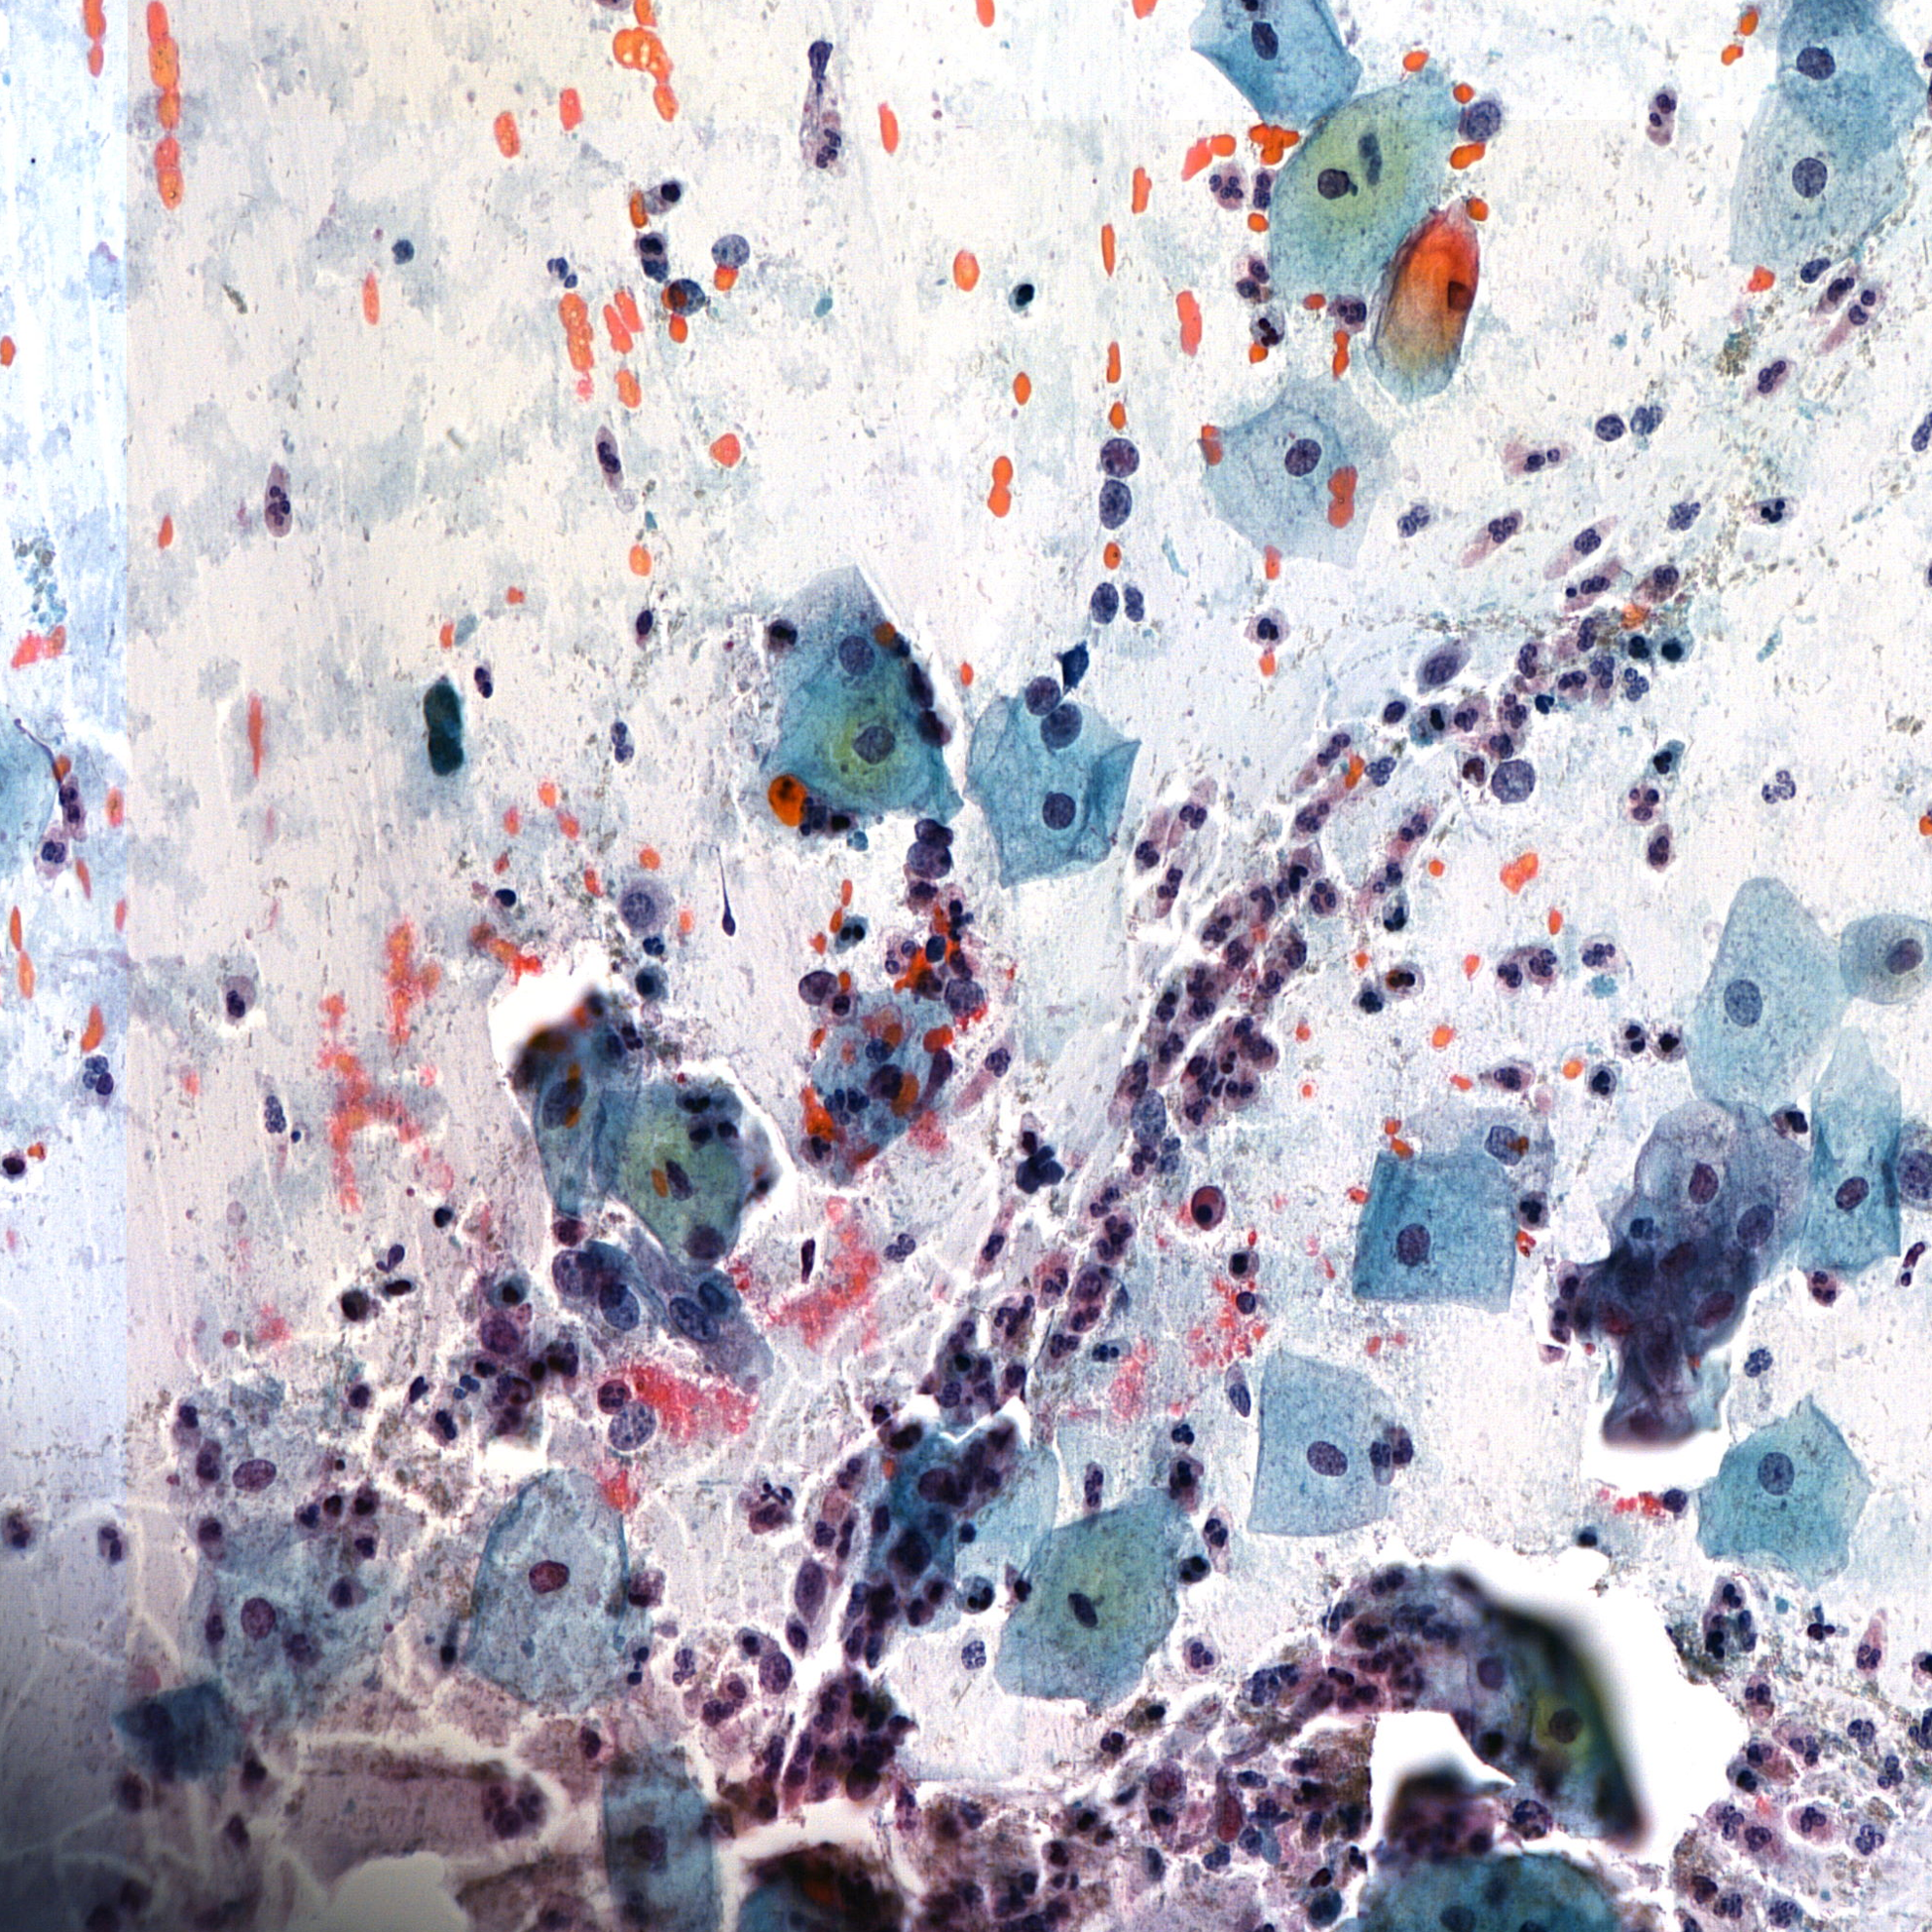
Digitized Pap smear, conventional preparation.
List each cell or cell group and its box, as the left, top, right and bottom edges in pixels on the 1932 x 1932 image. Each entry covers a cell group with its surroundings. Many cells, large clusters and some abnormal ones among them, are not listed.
Abnormal cells (epithelial cell abnormality): left=464, top=1148, right=765, bottom=1401; left=503, top=1259, right=817, bottom=1520
Normal cells (NILM): left=1600, top=1318, right=1931, bottom=1682; left=113, top=1414, right=403, bottom=1710; left=1266, top=1472, right=1669, bottom=1802; left=1262, top=1687, right=1712, bottom=1932